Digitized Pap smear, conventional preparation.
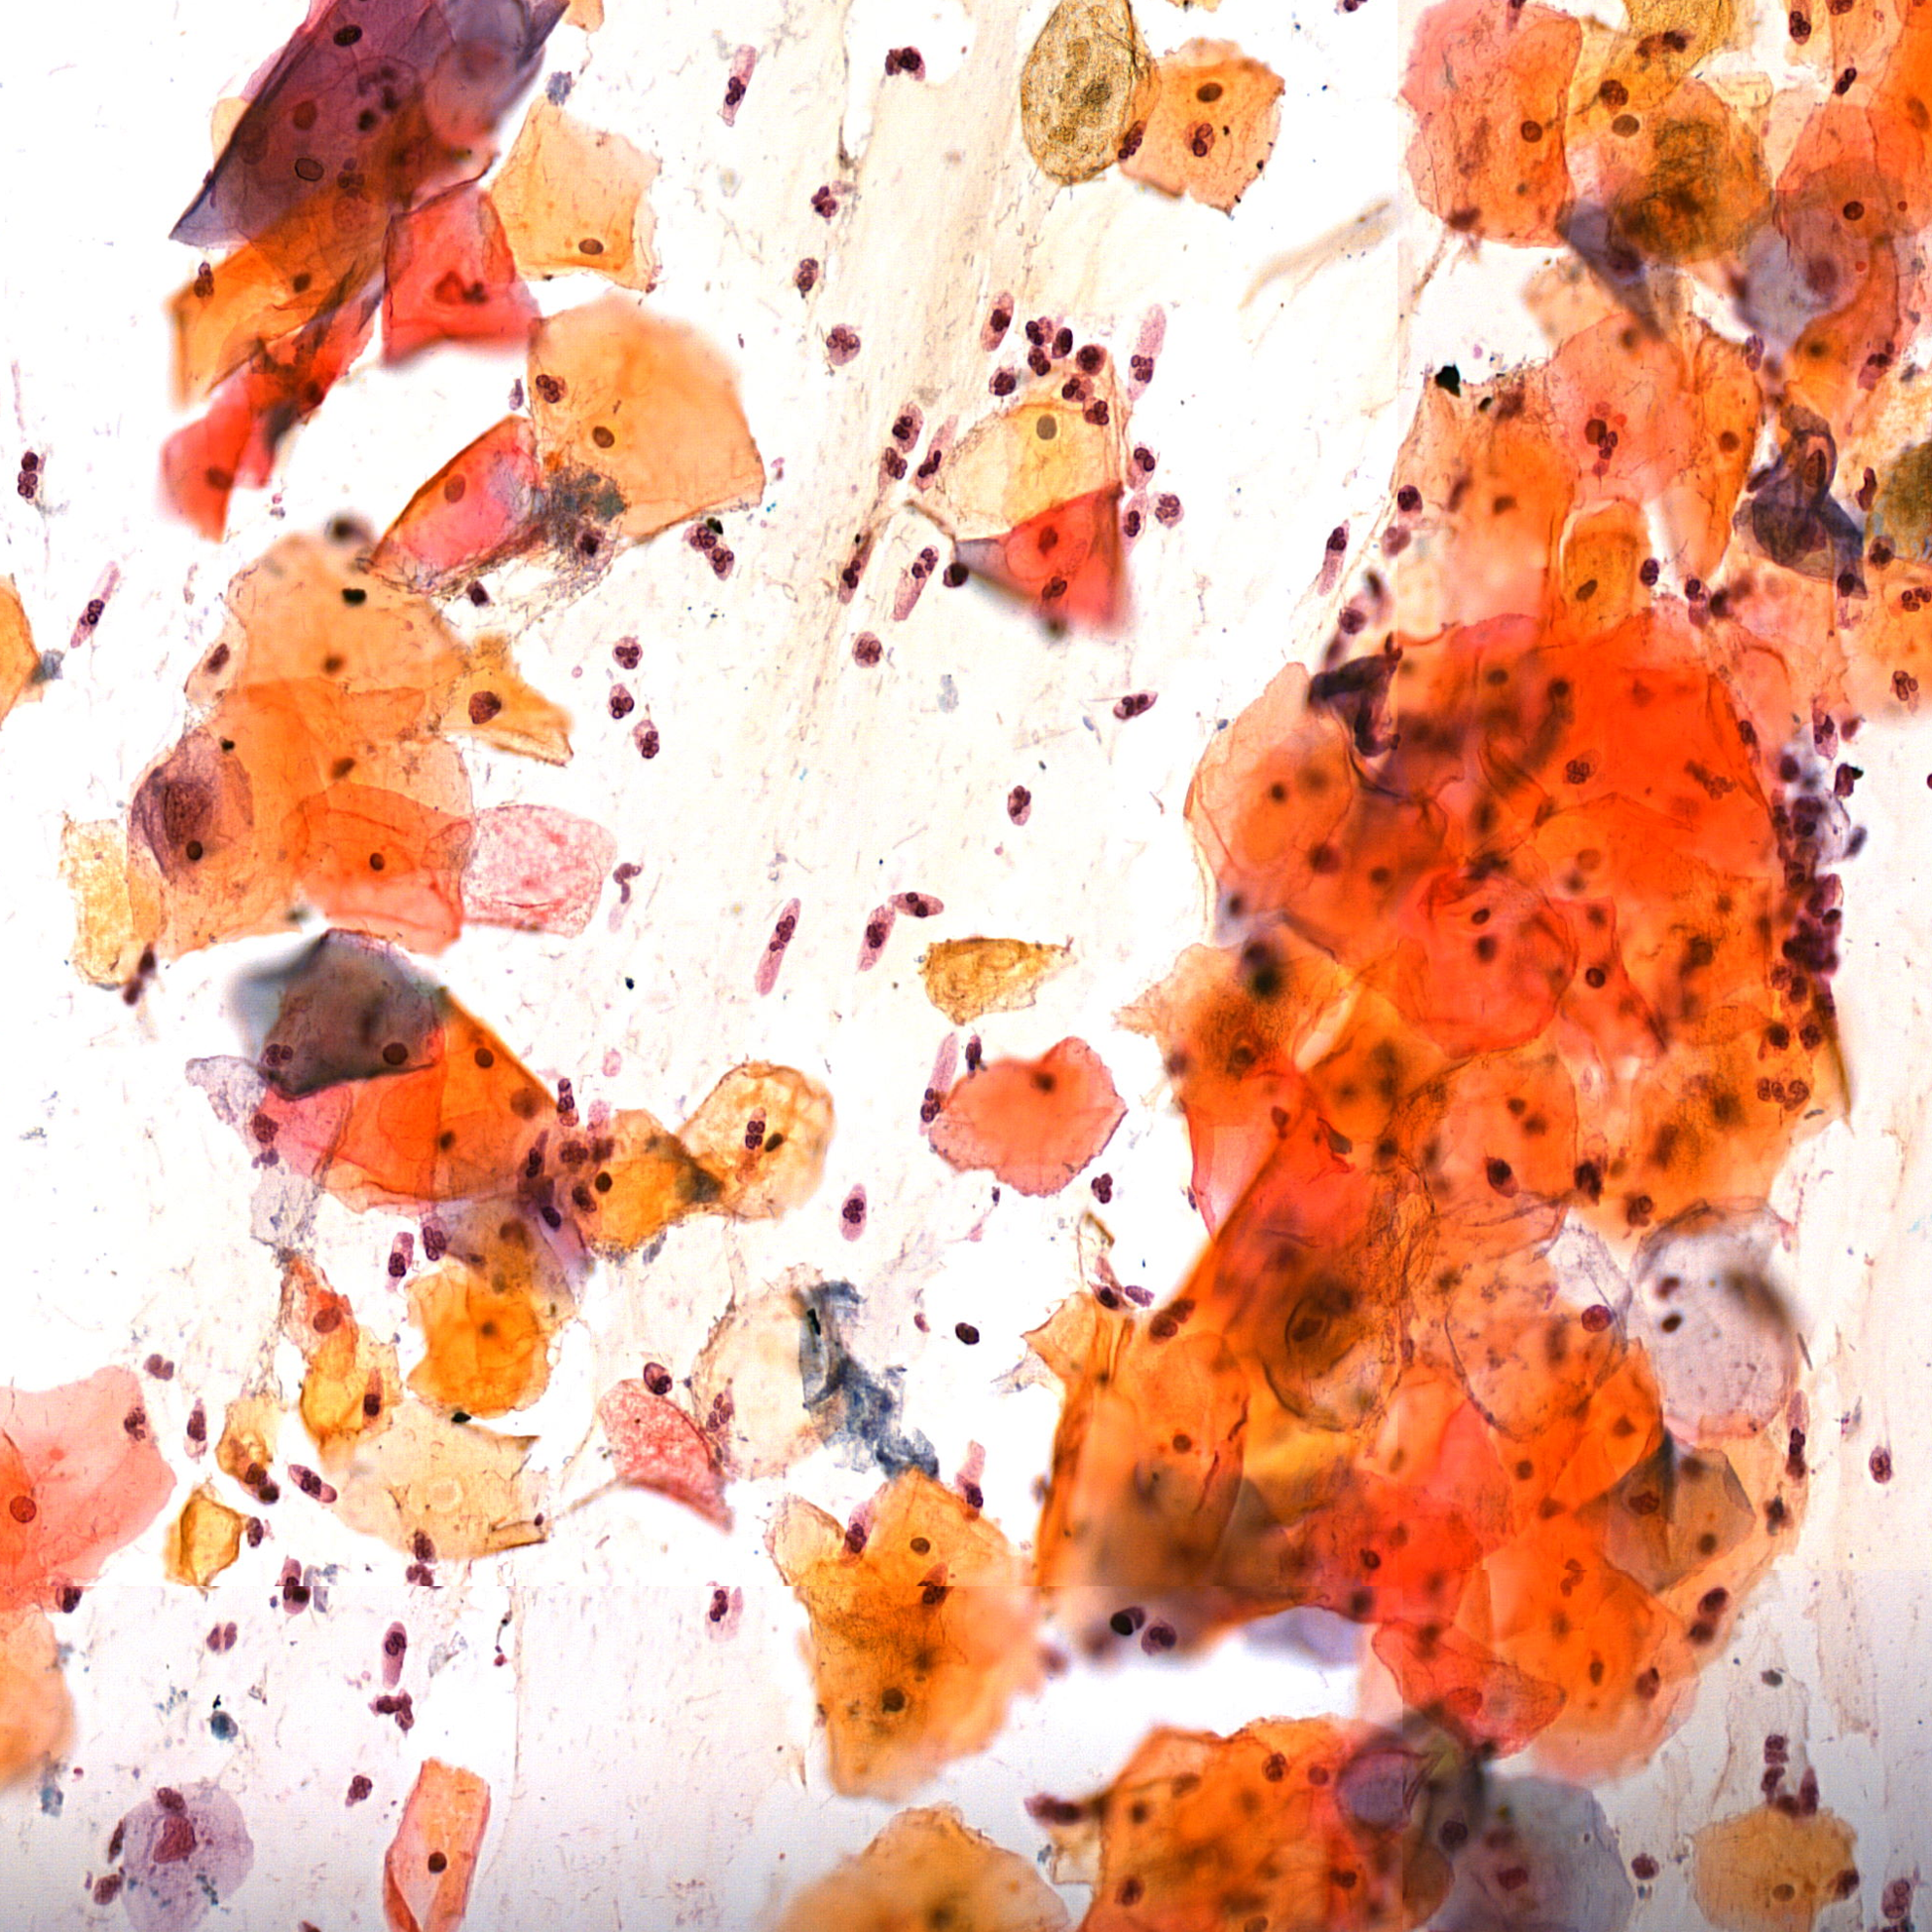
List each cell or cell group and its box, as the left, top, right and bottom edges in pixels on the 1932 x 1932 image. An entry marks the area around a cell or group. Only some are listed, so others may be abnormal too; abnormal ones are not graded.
No epithelial abnormality (NILM) at left=1640, top=121, right=1932, bottom=438
No epithelial abnormality (NILM) at left=142, top=845, right=543, bottom=1204
Abnormal epithelial cells at left=24, top=1697, right=341, bottom=1932